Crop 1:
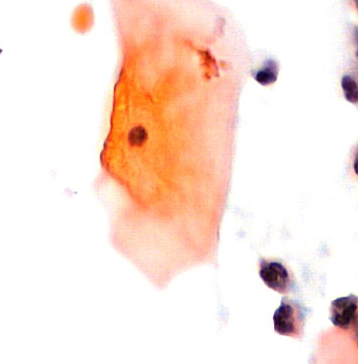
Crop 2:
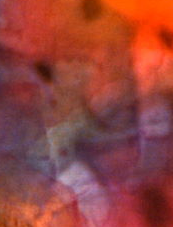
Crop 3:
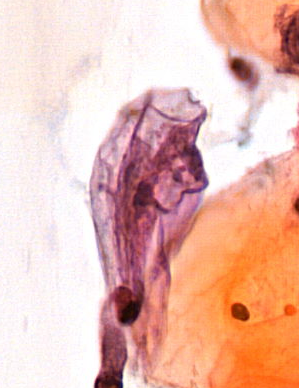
Papanicolaou-stained cervical smear.
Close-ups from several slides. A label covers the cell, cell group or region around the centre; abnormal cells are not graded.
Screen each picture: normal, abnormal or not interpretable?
Crop 1: no epithelial abnormality (NILM)
Crop 2: unsuitable for assessment
Crop 3: no epithelial abnormality (NILM)